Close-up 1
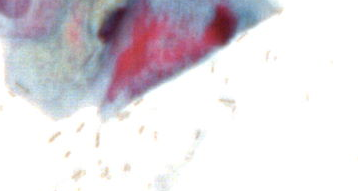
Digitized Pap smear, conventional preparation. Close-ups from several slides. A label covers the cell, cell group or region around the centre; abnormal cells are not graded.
Interpretation: not suitable for evaluation.
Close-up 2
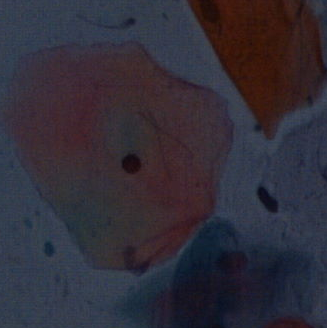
Read as normal cells (NILM).
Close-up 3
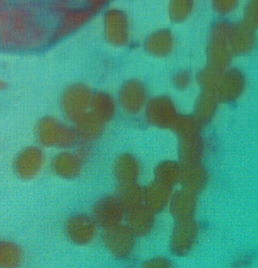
Classified as not suitable for evaluation.
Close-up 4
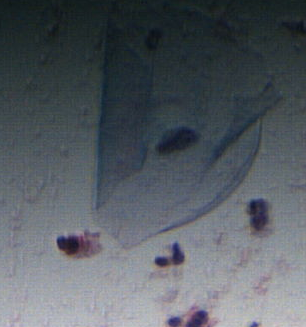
Seen here: normal cells (NILM).
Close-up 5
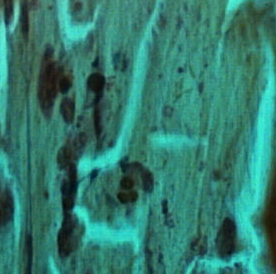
Seen here: not suitable for evaluation.
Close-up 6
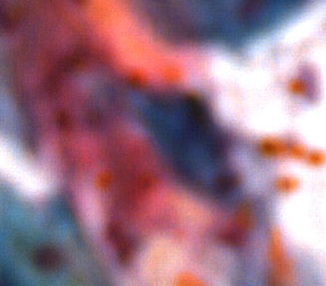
Not suitable for evaluation.
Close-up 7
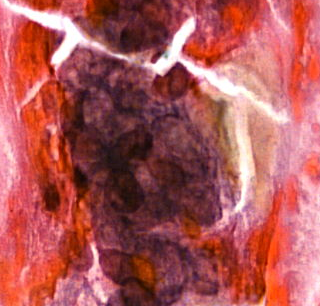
Read as not suitable for evaluation.
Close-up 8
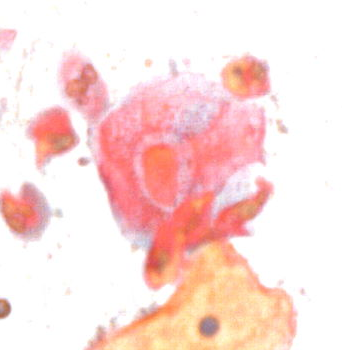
Seen here: not suitable for evaluation.